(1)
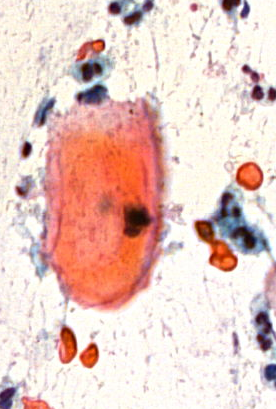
Papanicolaou-stained cervical smear.
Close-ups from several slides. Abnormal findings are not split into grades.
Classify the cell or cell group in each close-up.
Seen here: not suitable for evaluation.
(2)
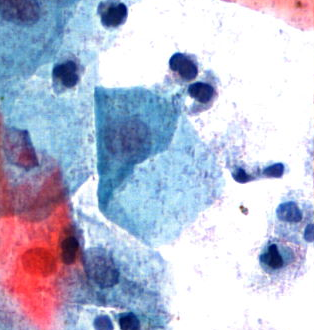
Interpretation: epithelial cell abnormality.
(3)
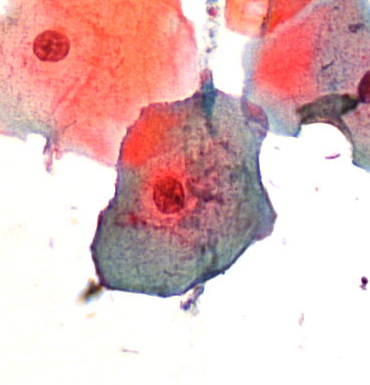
Read as normal cells (NILM).
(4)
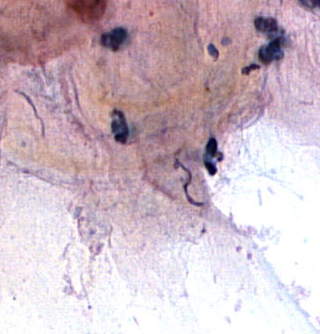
Not suitable for evaluation.
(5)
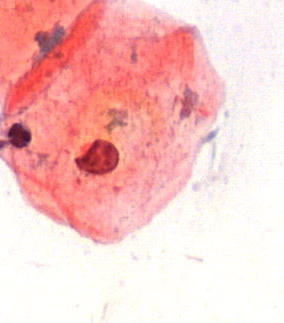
Seen here: normal cells (NILM).
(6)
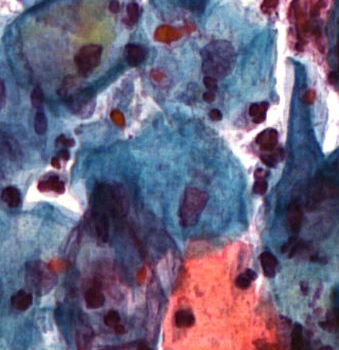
Classified as normal cells (NILM).
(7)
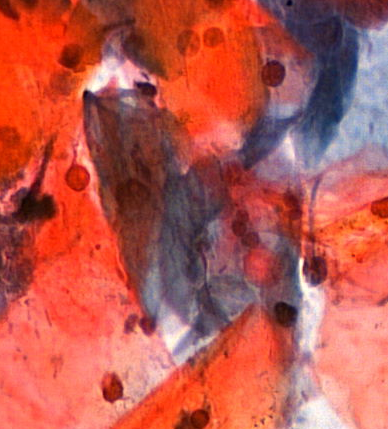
Read as normal cells (NILM).
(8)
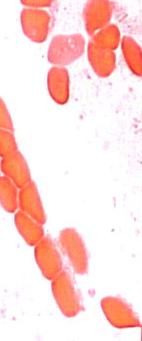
Classified as not suitable for evaluation.